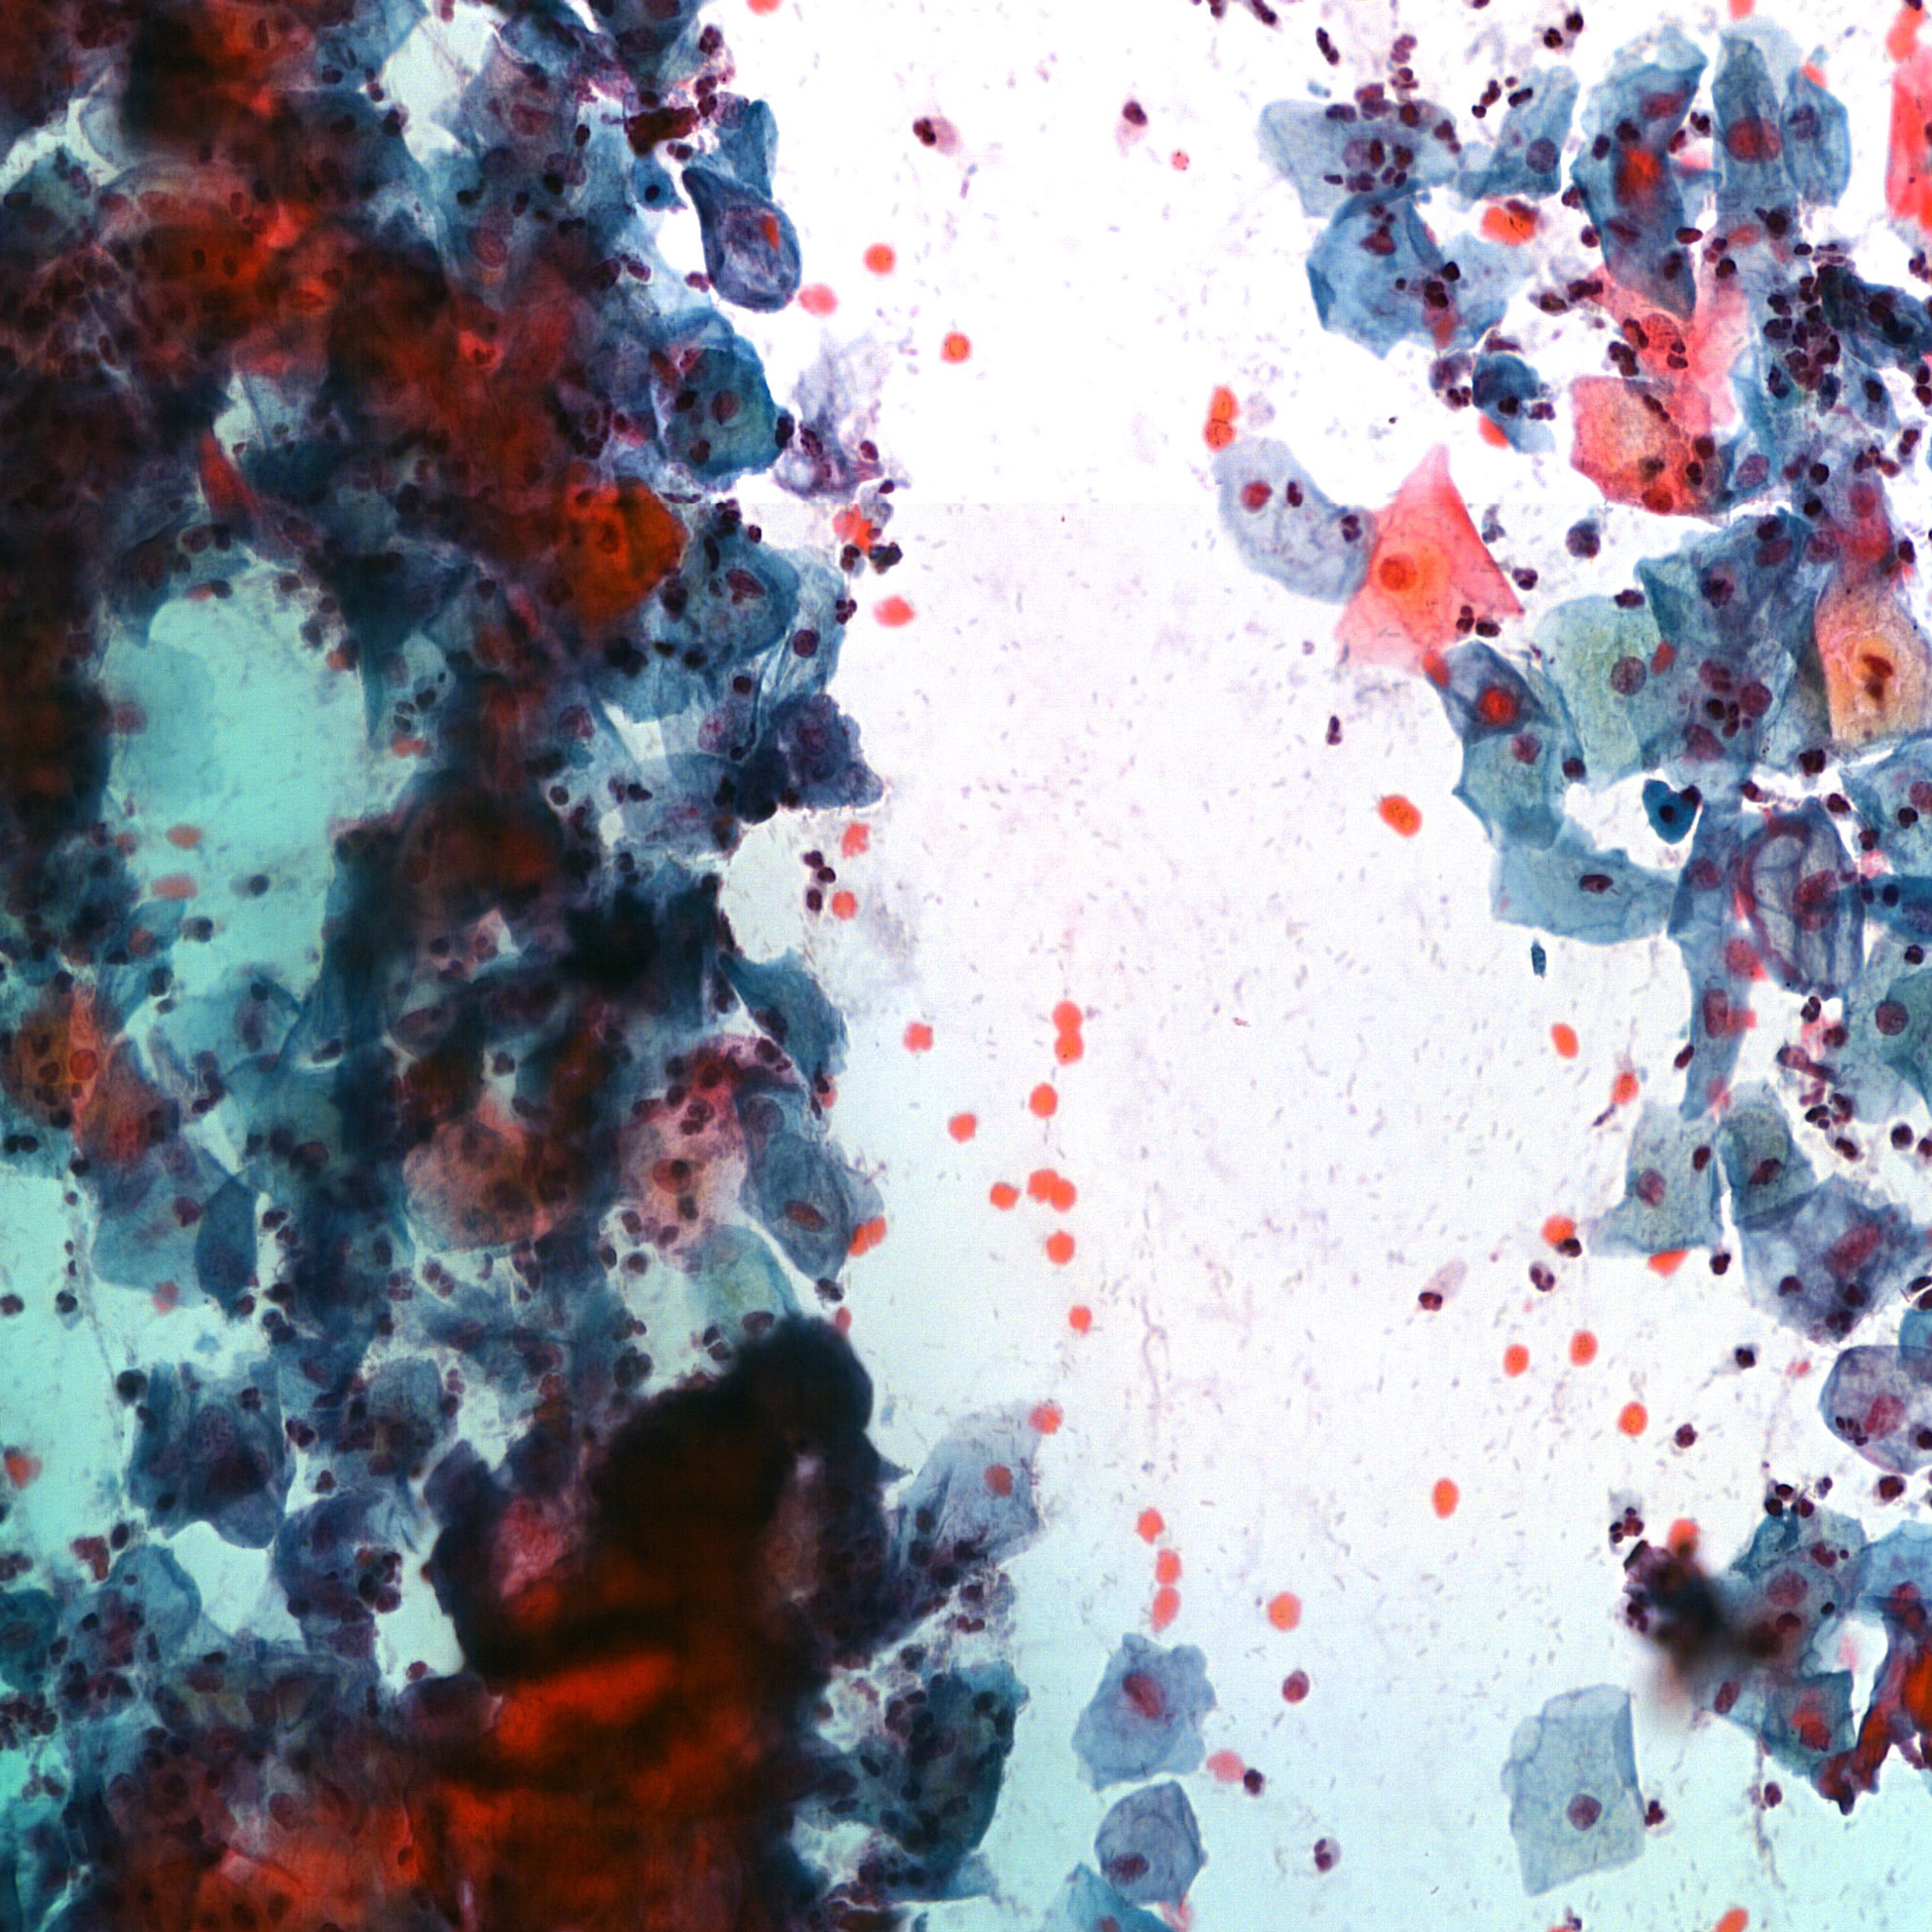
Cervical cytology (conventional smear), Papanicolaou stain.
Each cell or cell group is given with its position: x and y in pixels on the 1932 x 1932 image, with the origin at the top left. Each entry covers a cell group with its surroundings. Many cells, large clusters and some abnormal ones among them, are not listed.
Abnormal cells (epithelial cell abnormality): x=758, y=644
Normal, NILM: x=765, y=245; x=712, y=399; x=1302, y=521; x=1897, y=532; x=806, y=1185; x=1883, y=1395; x=979, y=1485; x=1145, y=1710; x=1579, y=1765